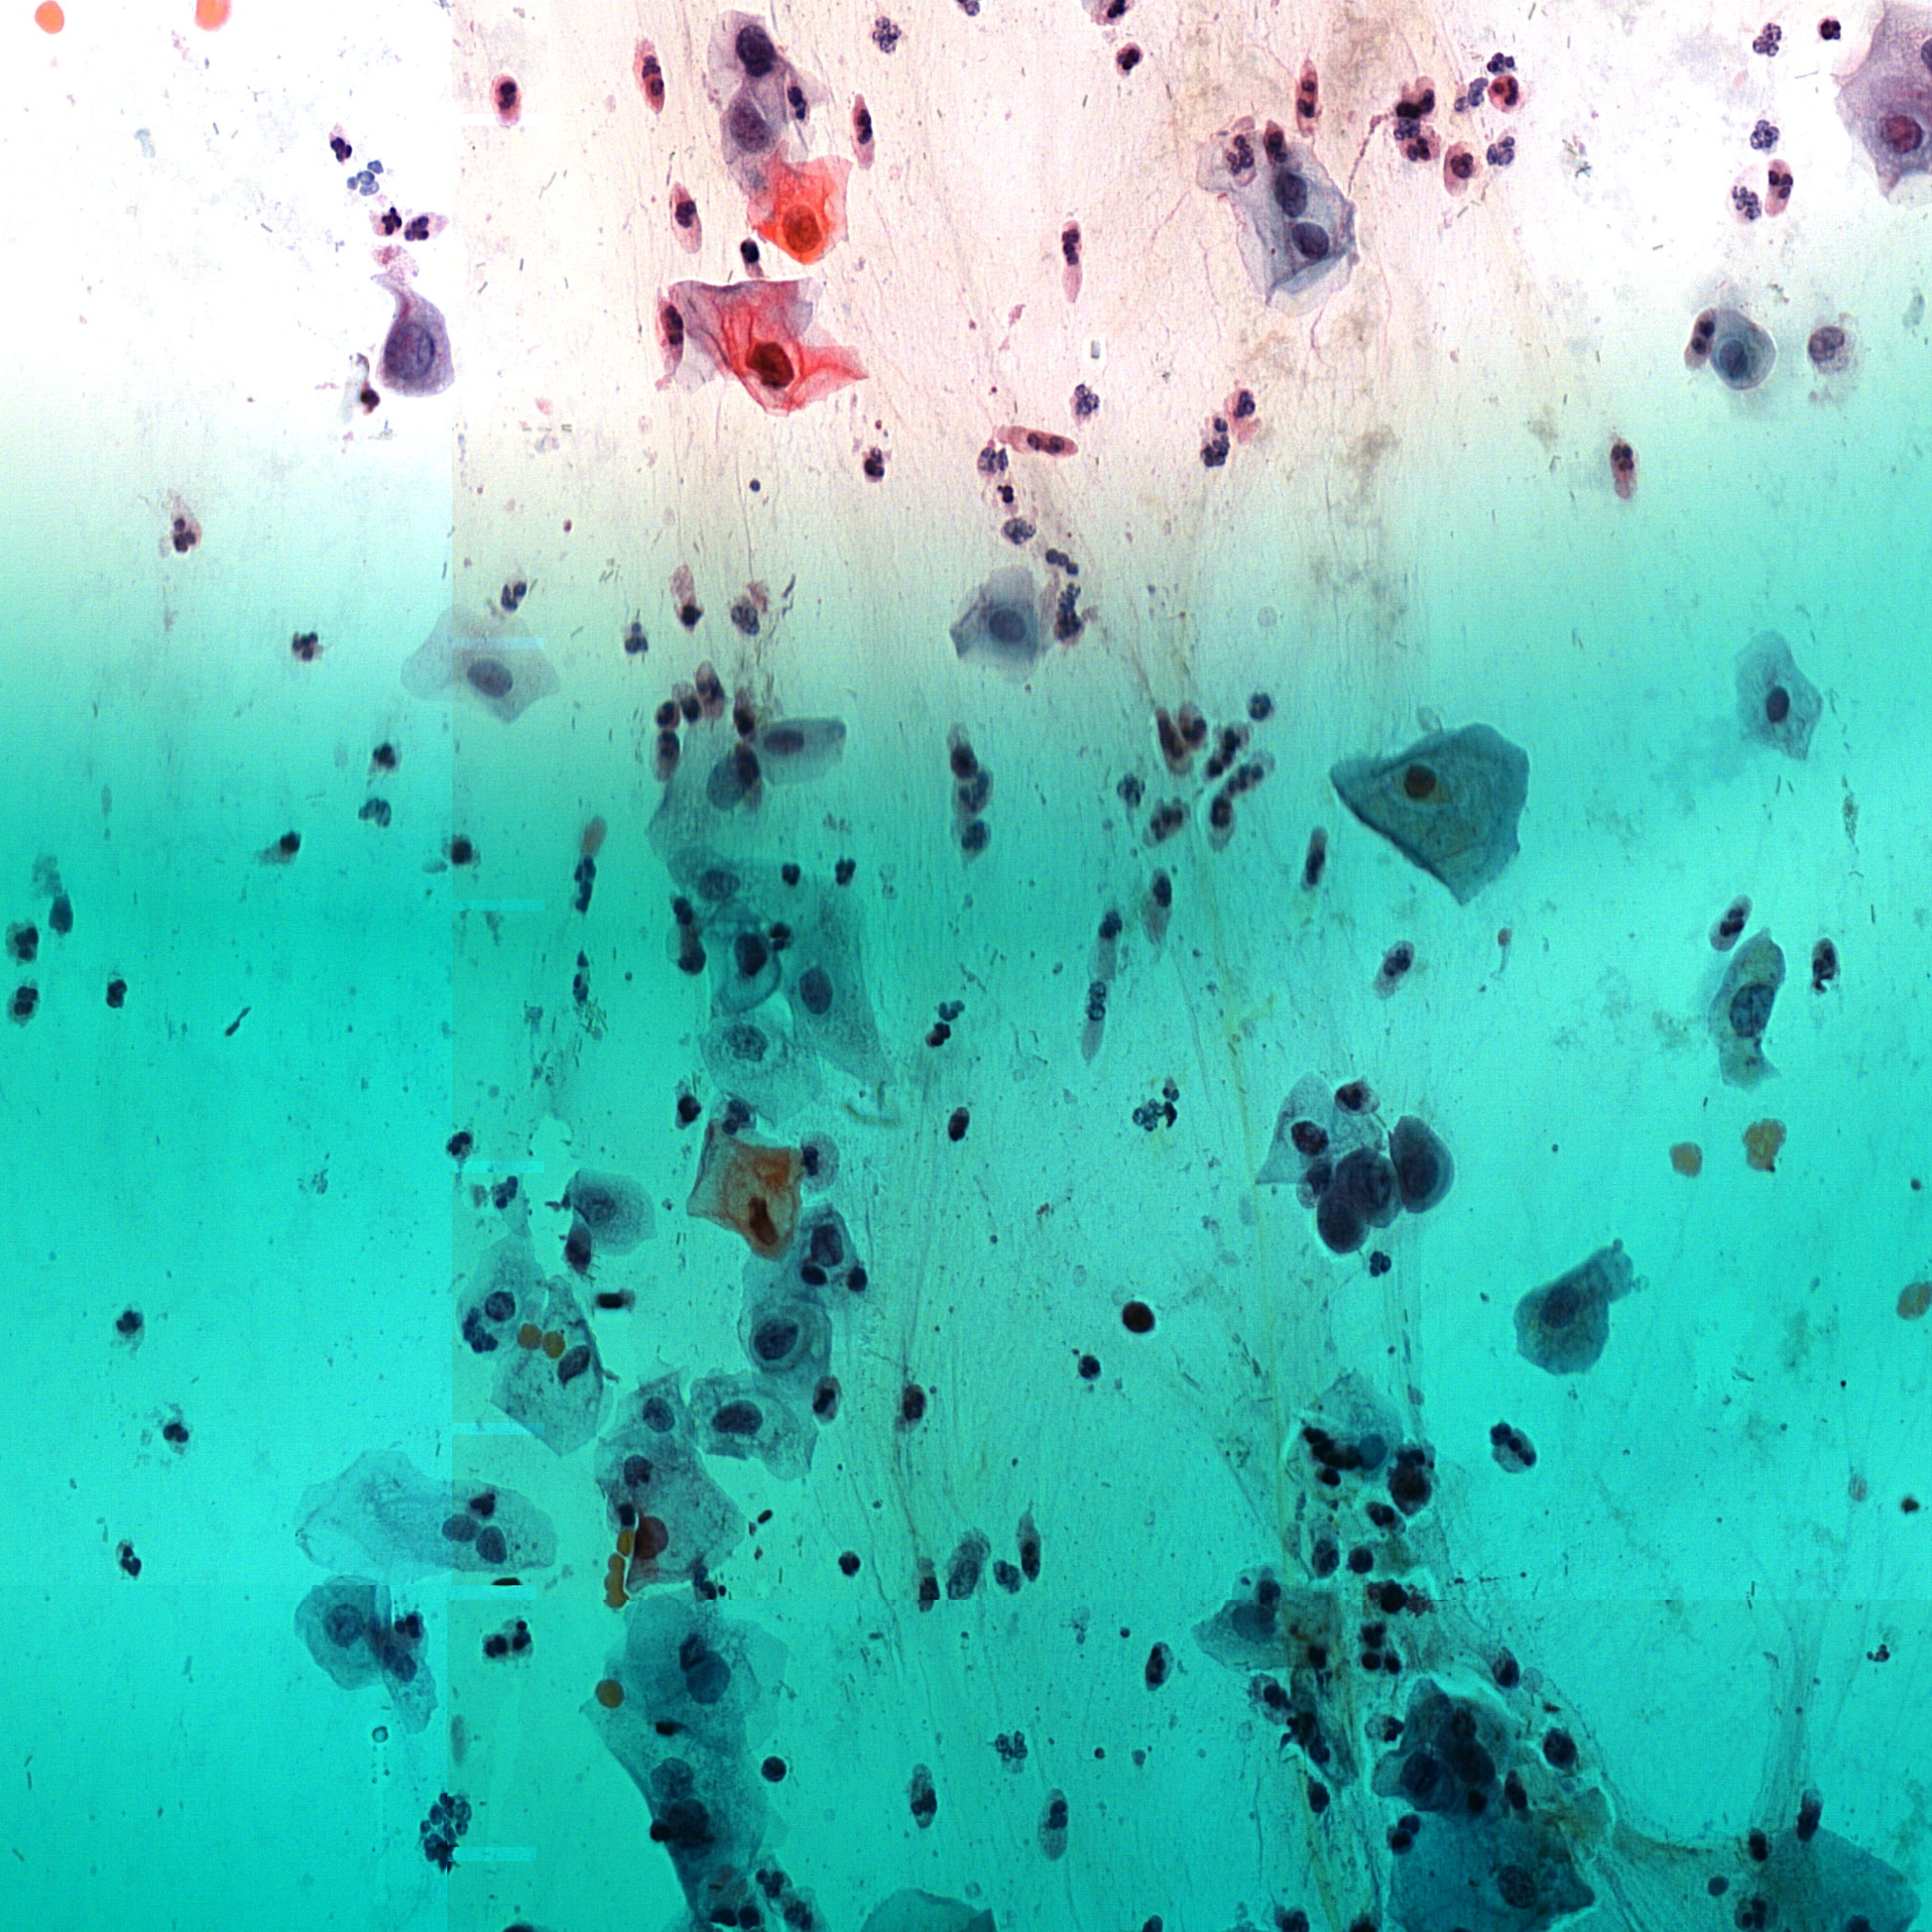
Cervical cytology (conventional smear), Papanicolaou stain.
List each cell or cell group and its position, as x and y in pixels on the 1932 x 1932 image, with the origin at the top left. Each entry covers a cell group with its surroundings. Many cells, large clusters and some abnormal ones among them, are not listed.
- x=690, y=40: abnormal cells (epithelial cell abnormality)
- x=1896, y=118: abnormal cells (epithelial cell abnormality)
- x=799, y=208: abnormal cells (epithelial cell abnormality)
- x=738, y=344: abnormal cells (epithelial cell abnormality)
- x=1359, y=771: normal cells (NILM)
- x=1390, y=977: not interpretable
- x=1561, y=1138: not interpretable
- x=1663, y=1162: not interpretable
- x=178, y=1423: not interpretable
- x=29, y=1472: not interpretable
- x=721, y=1539: abnormal cells (epithelial cell abnormality)